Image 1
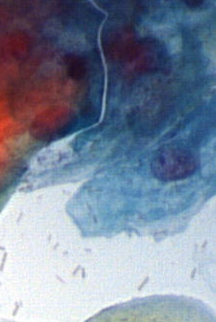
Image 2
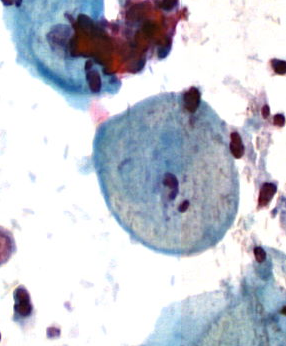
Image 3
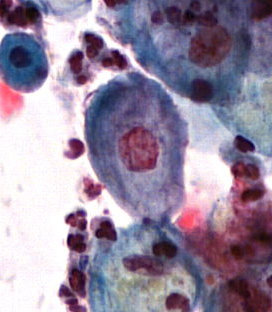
Papanicolaou-stained cervical smear.
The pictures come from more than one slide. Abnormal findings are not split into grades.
Image 1: epithelial cell abnormality
Image 2: normal cells (NILM)
Image 3: epithelial cell abnormality